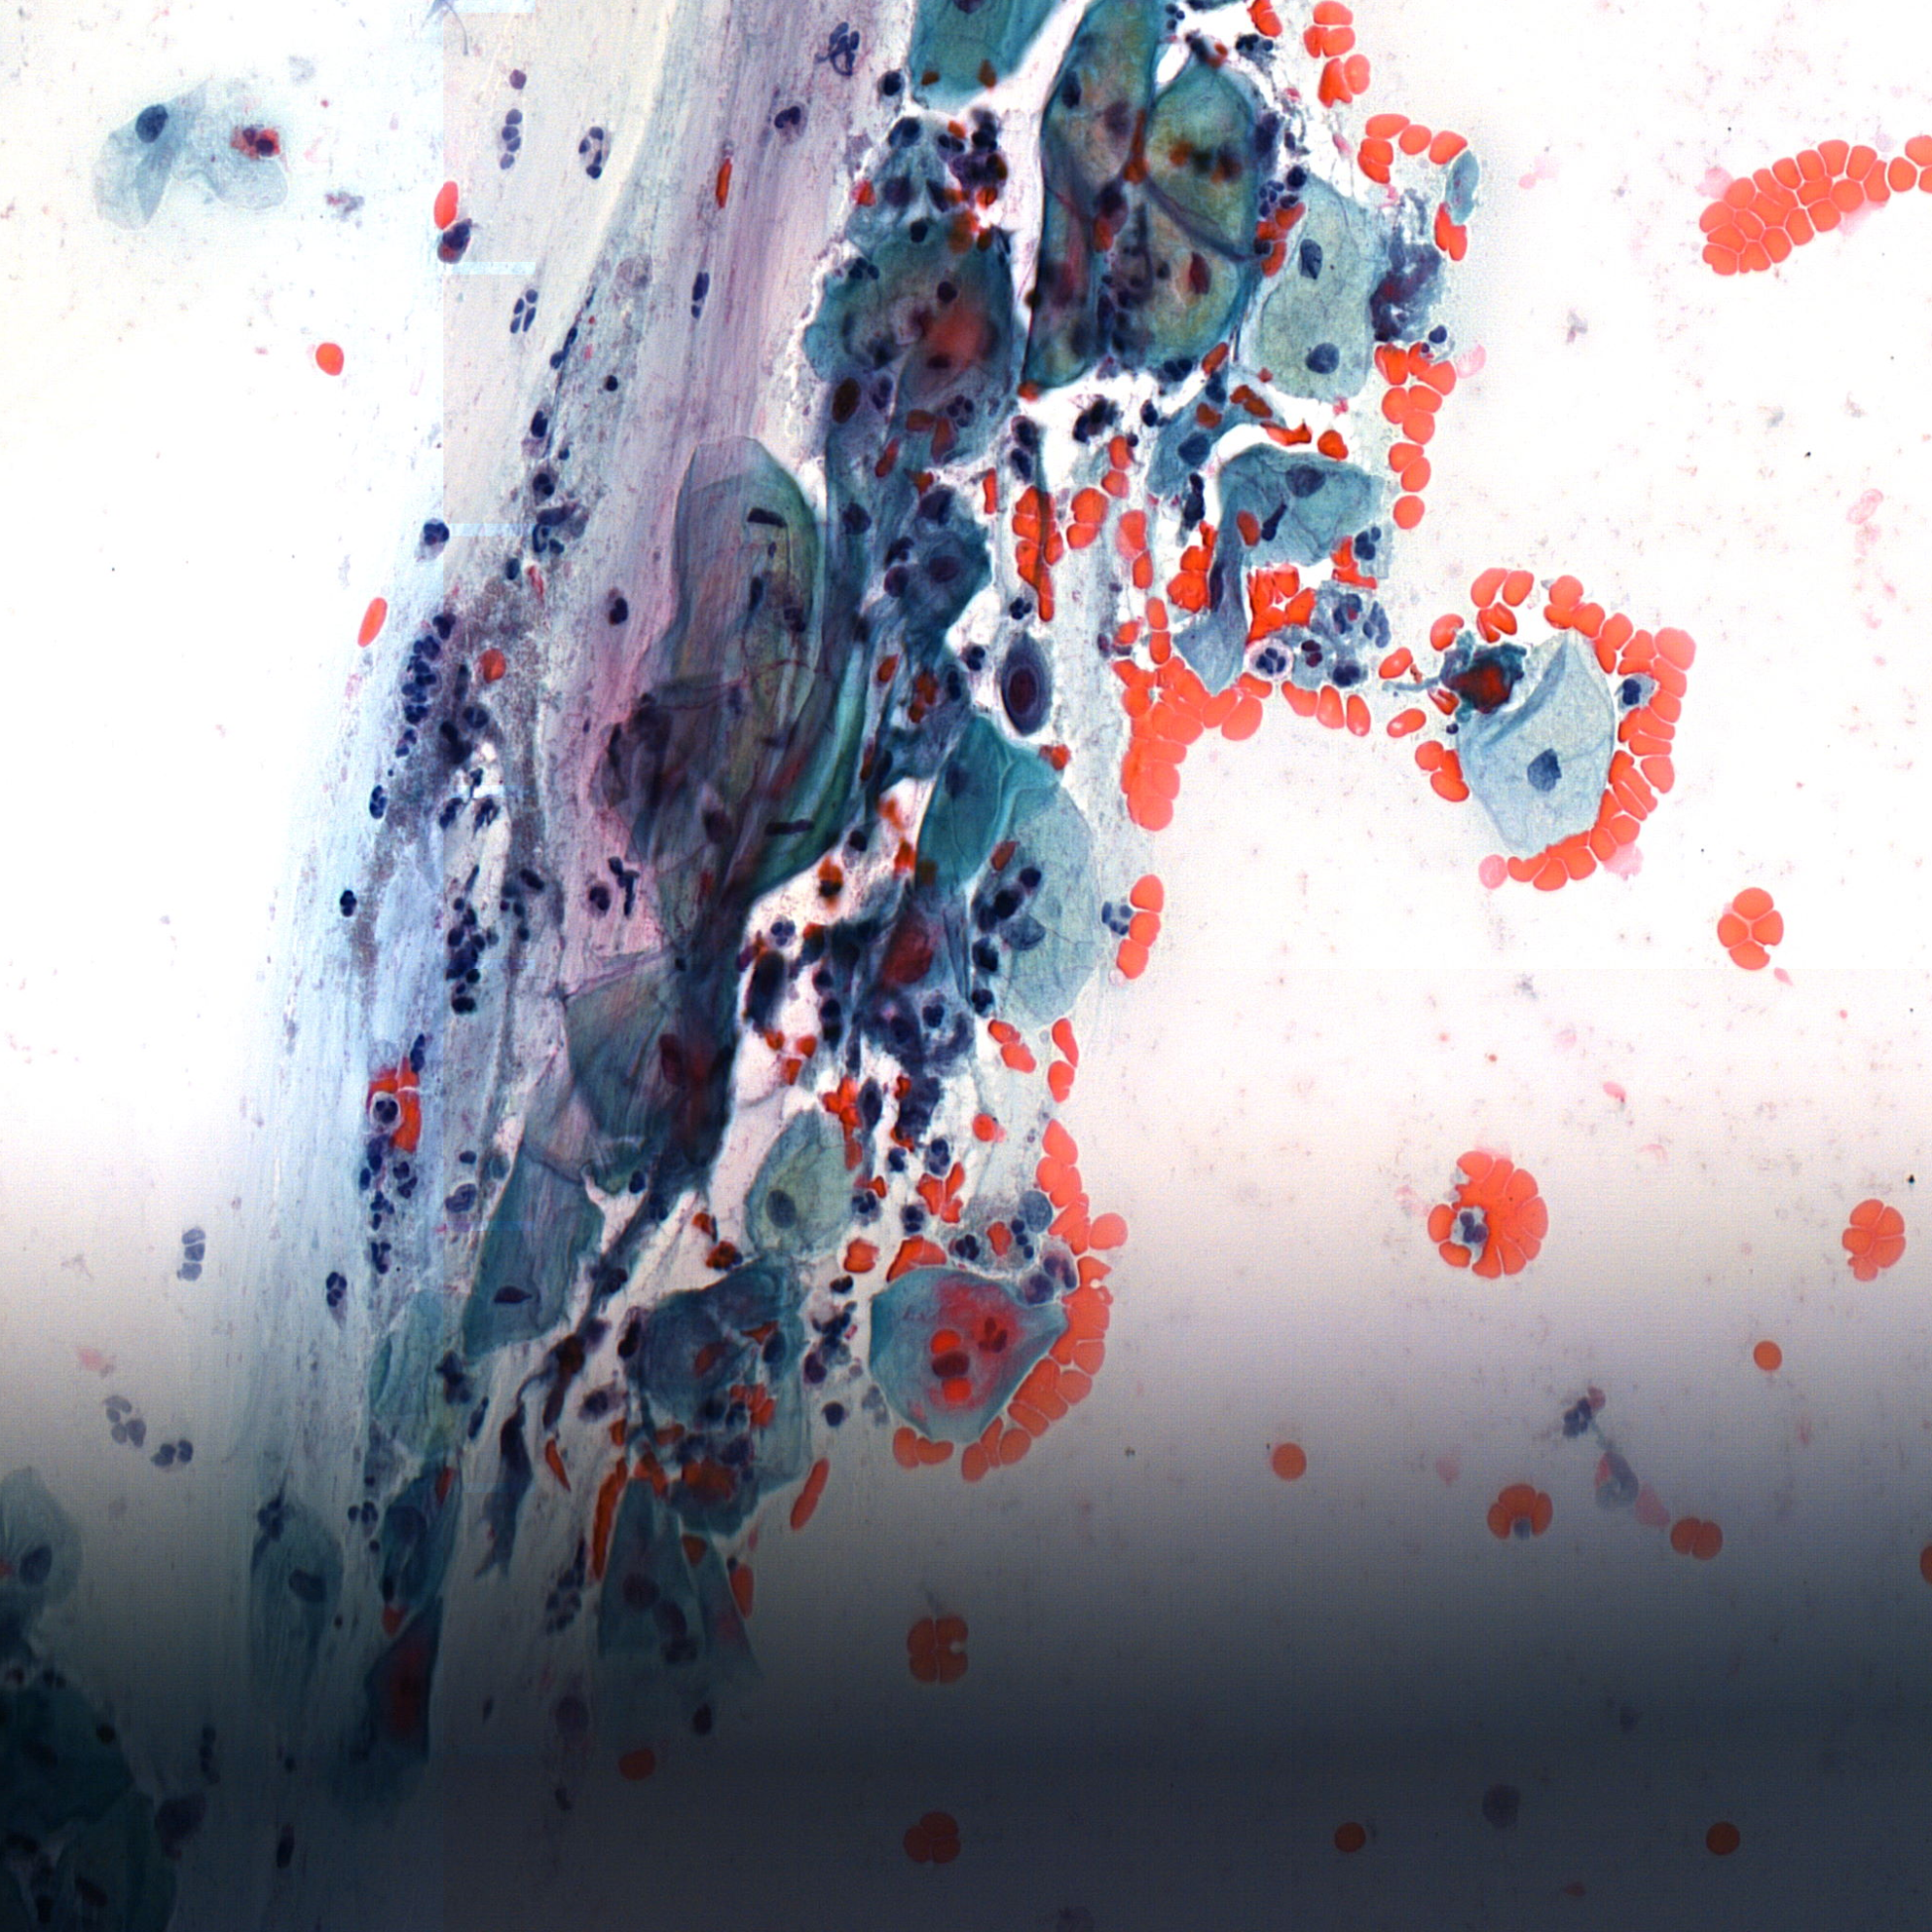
Conventional Pap smear, Papanicolaou stain, scanned with a 20x objective.
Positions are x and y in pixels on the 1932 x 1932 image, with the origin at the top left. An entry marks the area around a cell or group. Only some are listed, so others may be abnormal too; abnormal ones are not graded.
1. Normal cells (NILM): x=1125, y=35
2. Abnormal cells (epithelial cell abnormality): x=982, y=45
3. Normal cells (NILM): x=730, y=511
4. Normal cells (NILM): x=1586, y=755
5. Normal cells (NILM): x=526, y=1251